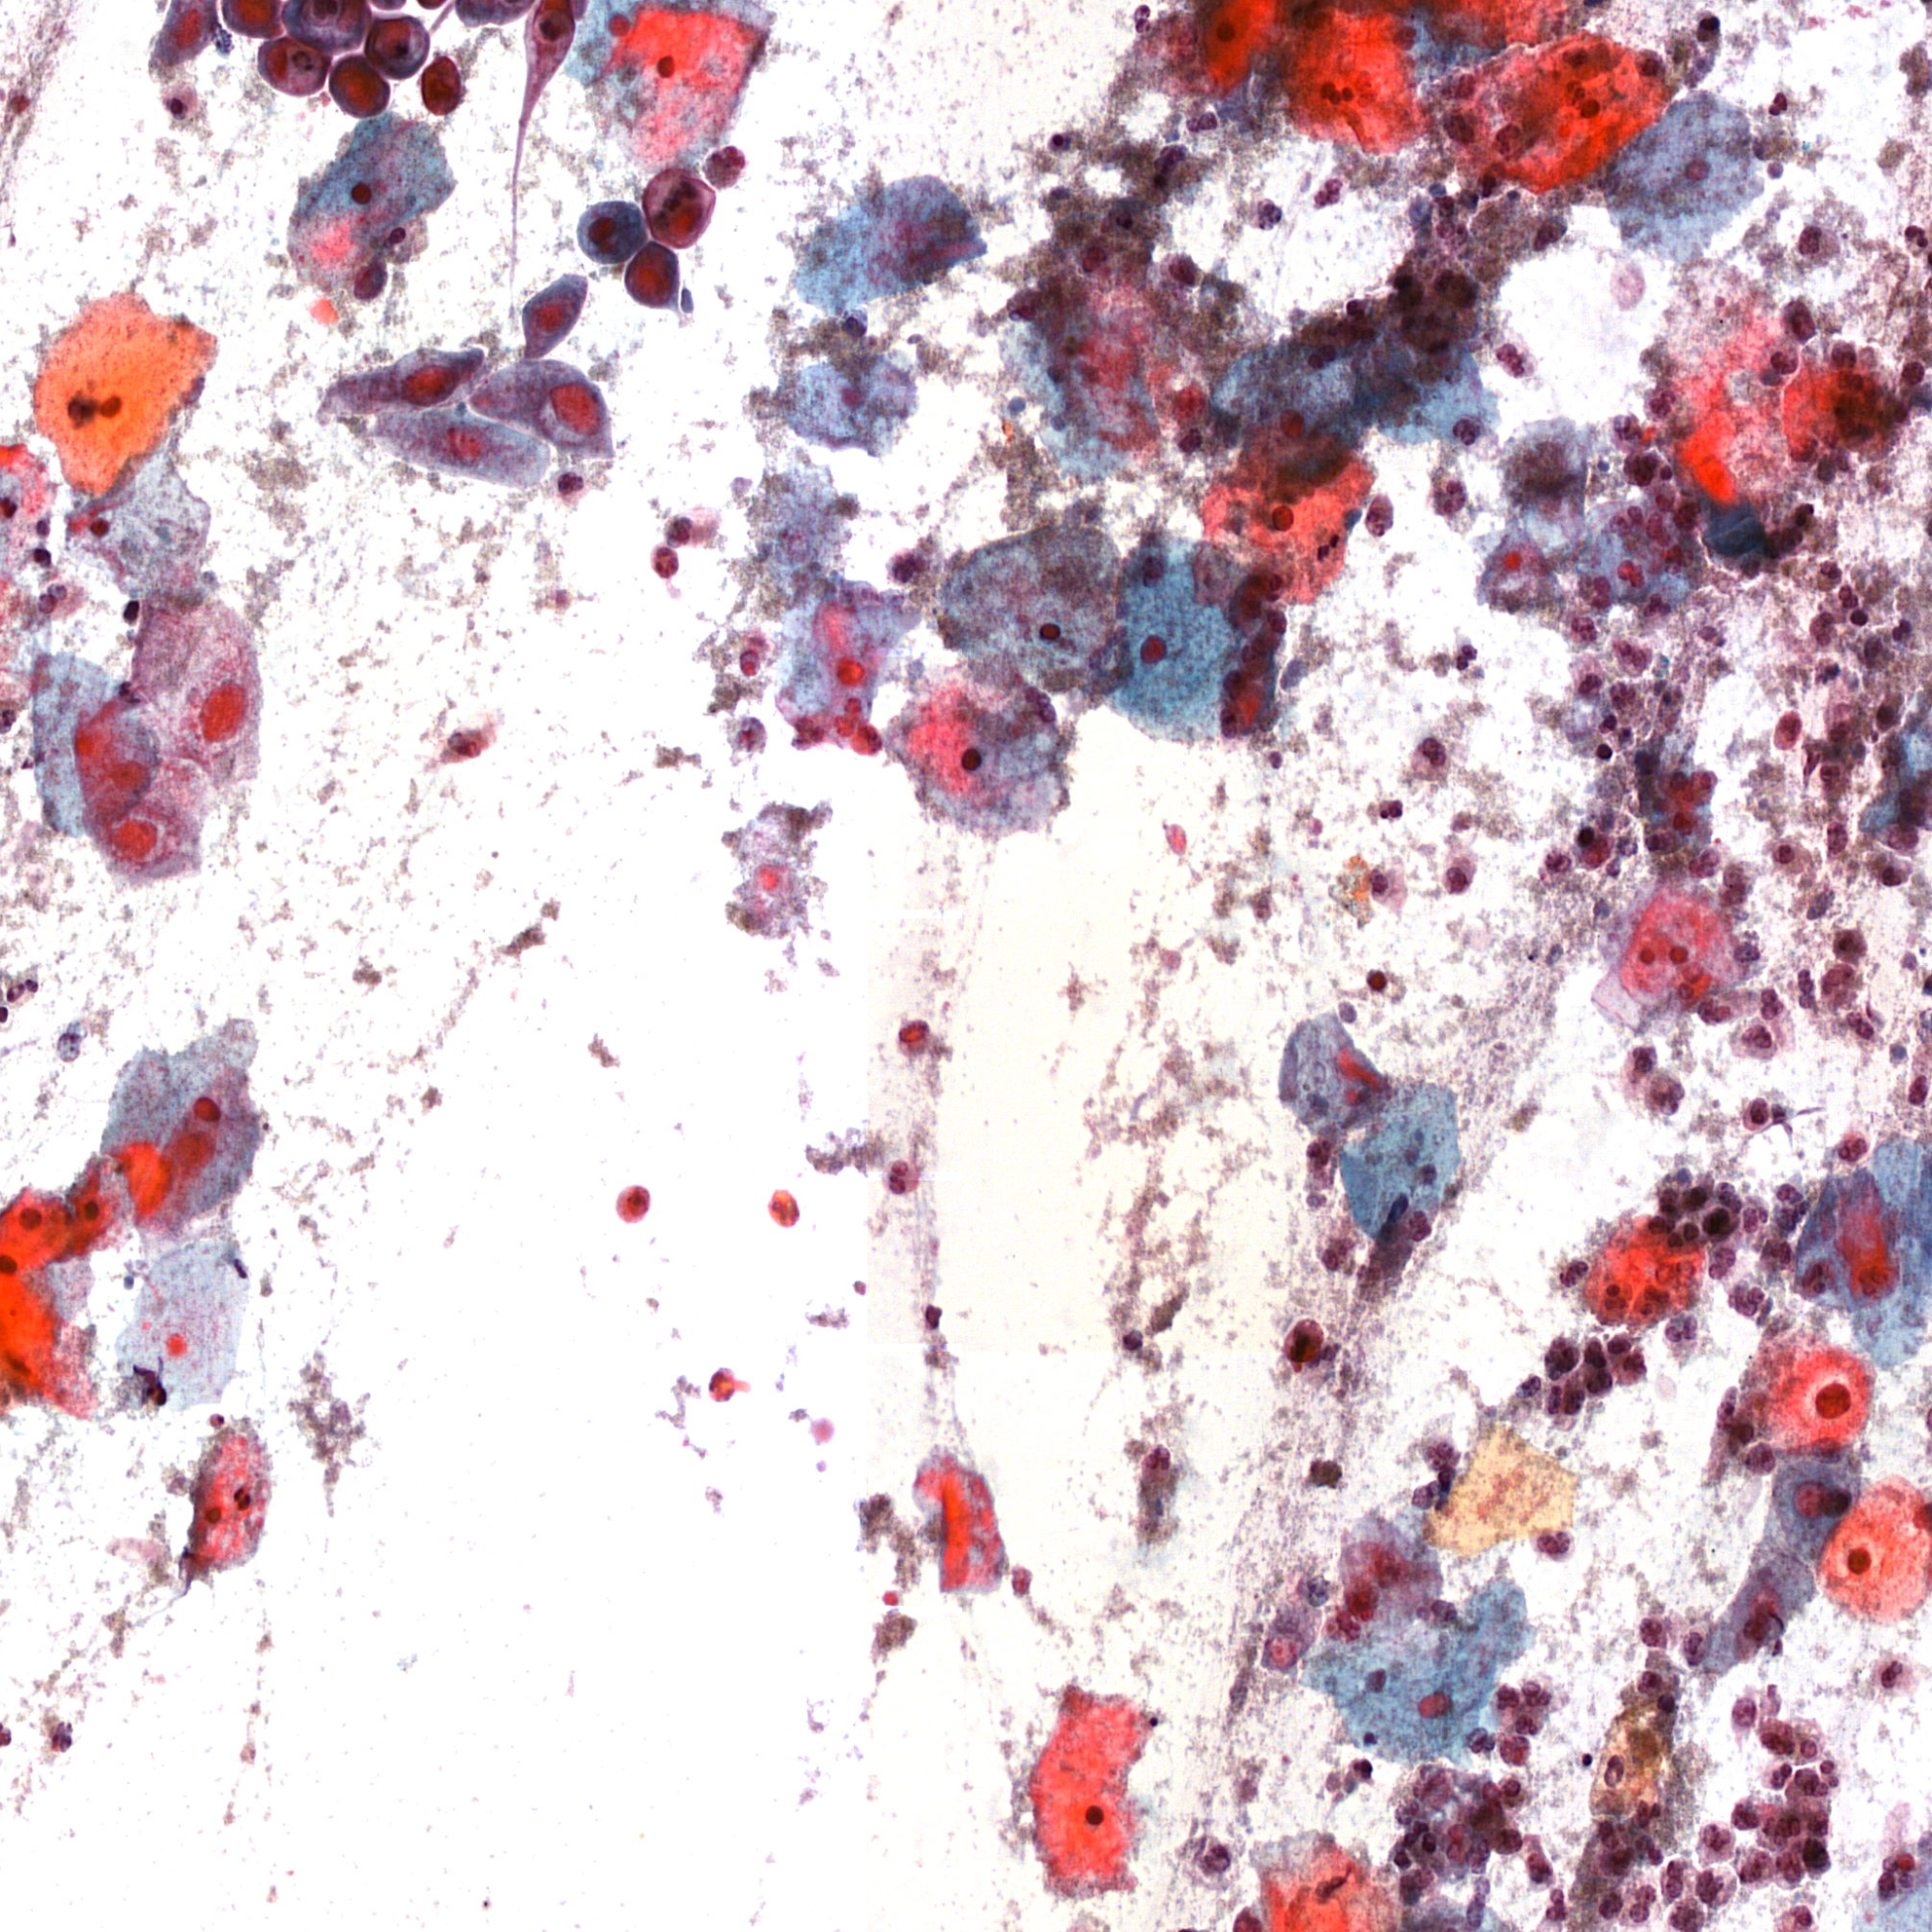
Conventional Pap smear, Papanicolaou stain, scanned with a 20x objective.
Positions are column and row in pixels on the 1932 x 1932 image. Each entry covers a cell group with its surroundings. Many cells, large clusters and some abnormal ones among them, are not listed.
1. Normal cells (NILM): column 696, row 137
2. Normal cells (NILM): column 139, row 394
3. Normal cells (NILM): column 836, row 400
4. Abnormal epithelial cells: column 468, row 416
5. Normal cells (NILM): column 1706, row 989
6. Normal cells (NILM): column 184, row 1097
7. Normal cells (NILM): column 1403, row 1154
8. Not interpretable: column 1667, row 1307
9. Normal cells (NILM): column 35, row 1309
10. Normal cells (NILM): column 1816, row 1388
11. Not interpretable: column 1503, row 1488
12. Normal cells (NILM): column 1859, row 1568
13. Normal cells (NILM): column 1411, row 1697
14. Normal cells (NILM): column 1080, row 1766
15. Normal cells (NILM): column 1364, row 1887